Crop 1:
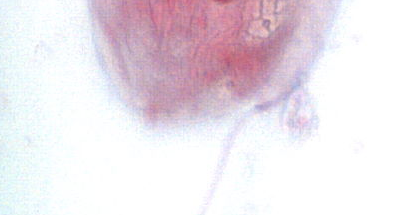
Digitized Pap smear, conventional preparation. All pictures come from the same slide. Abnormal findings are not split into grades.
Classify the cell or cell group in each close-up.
Read as not suitable for evaluation.
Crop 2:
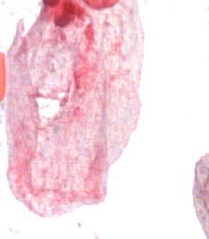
Seen here: not suitable for evaluation.
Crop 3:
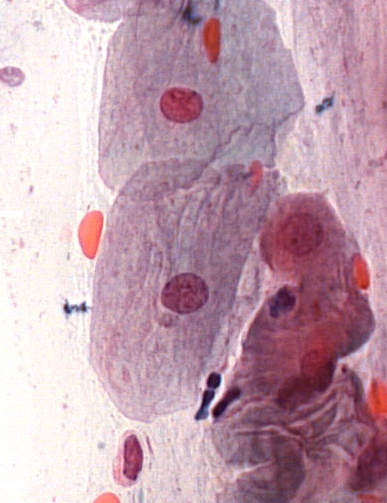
No epithelial abnormality (NILM).